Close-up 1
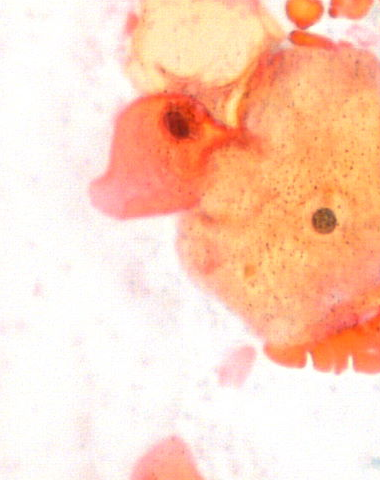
Cervical cytology (conventional smear), Papanicolaou stain.
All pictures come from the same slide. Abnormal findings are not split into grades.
Screening result: no epithelial abnormality (NILM)
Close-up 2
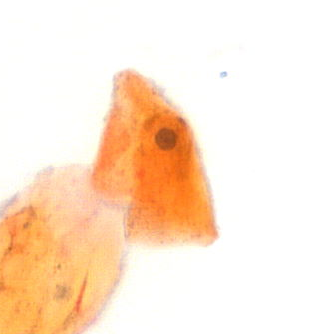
Screening result: no epithelial abnormality (NILM)
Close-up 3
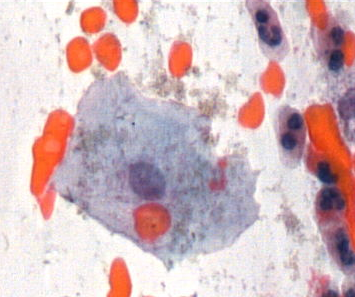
Screening result: no epithelial abnormality (NILM)